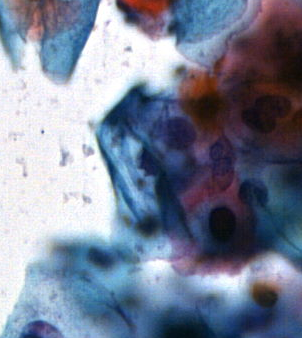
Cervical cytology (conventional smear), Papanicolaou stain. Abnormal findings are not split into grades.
Interpretation: normal cells (NILM).